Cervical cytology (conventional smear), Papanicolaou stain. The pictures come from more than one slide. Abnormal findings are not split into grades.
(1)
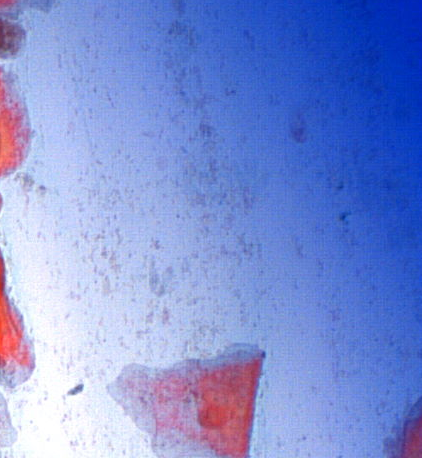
Classified as not interpretable.
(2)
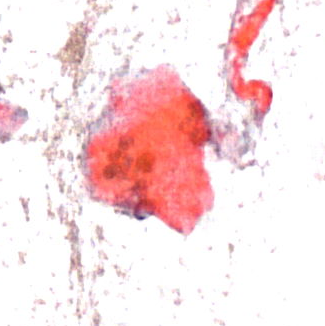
Interpretation: normal, NILM.